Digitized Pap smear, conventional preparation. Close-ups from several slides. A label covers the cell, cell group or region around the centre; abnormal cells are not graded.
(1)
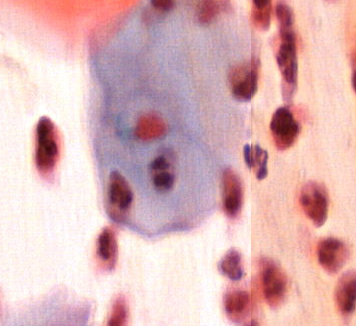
Interpretation: unsuitable for assessment.
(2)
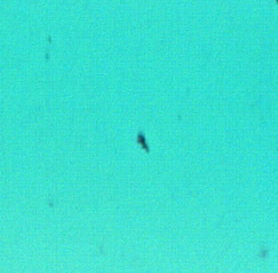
Read as unsuitable for assessment.
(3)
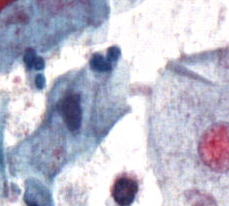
Interpretation: unsuitable for assessment.
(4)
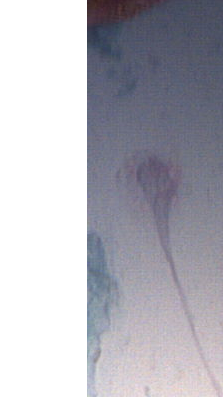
Classified as unsuitable for assessment.
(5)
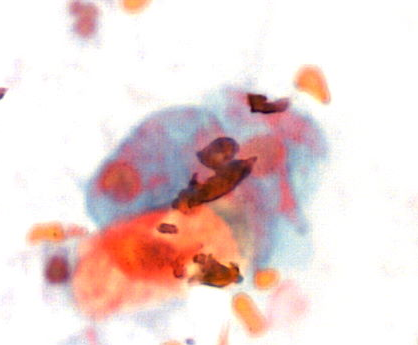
Seen here: negative for intraepithelial lesion or malignancy (NILM).